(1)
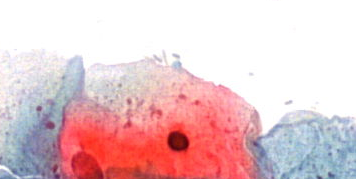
Papanicolaou-stained cervical smear.
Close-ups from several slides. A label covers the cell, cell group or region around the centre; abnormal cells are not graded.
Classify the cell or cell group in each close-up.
Classified as not interpretable.
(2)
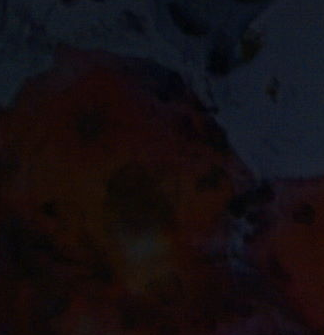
Read as not interpretable.
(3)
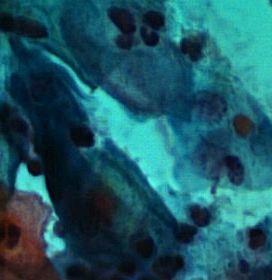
No epithelial abnormality (NILM).
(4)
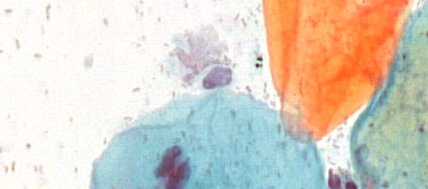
Read as not interpretable.
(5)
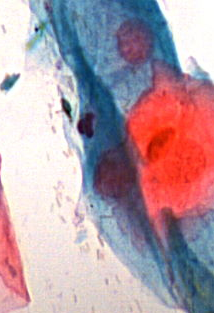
Seen here: no epithelial abnormality (NILM).
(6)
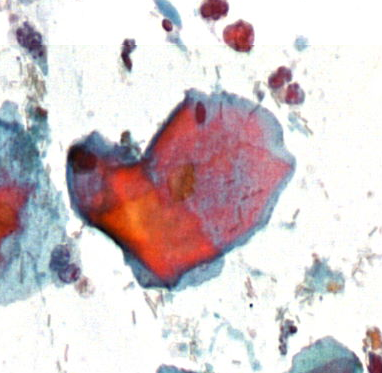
No epithelial abnormality (NILM).
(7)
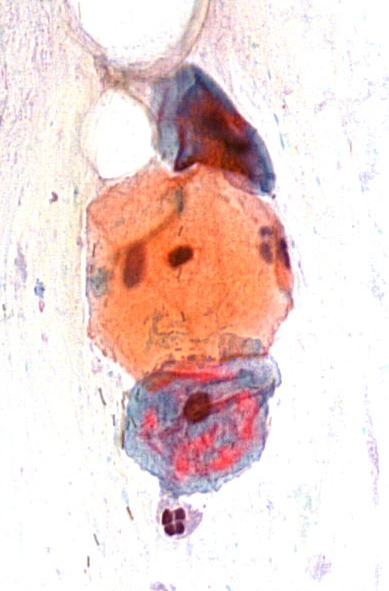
Seen here: no epithelial abnormality (NILM).
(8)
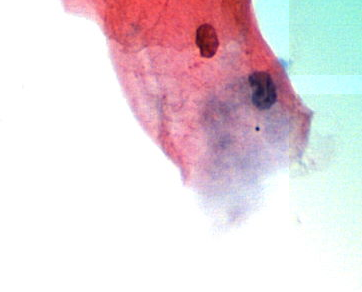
Interpretation: no epithelial abnormality (NILM).